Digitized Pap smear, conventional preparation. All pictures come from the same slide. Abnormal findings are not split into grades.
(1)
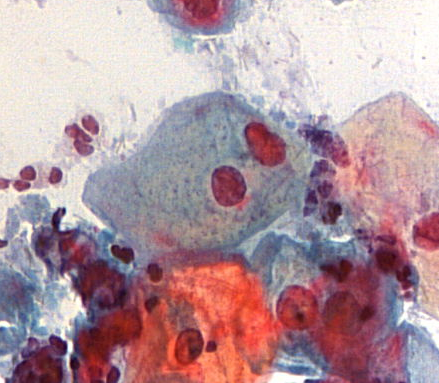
Screening result: normal, NILM
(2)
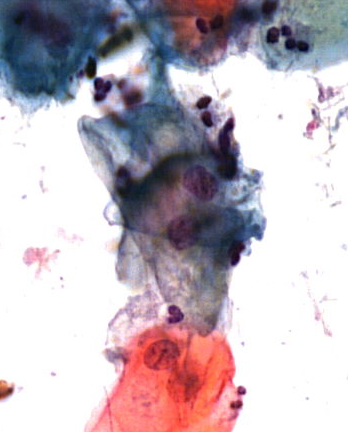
Screening result: normal, NILM
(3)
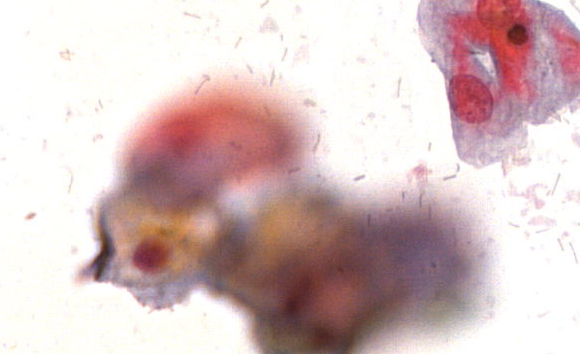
Screening result: unsuitable for assessment
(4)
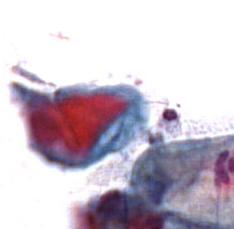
Screening result: abnormal cells (epithelial cell abnormality)
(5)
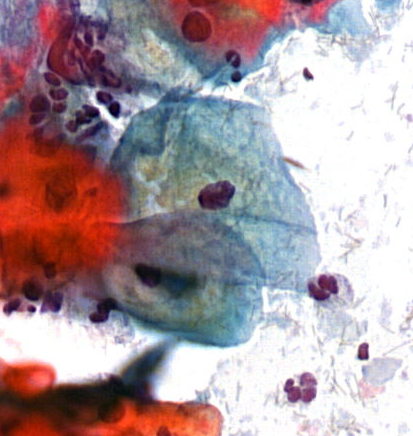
Screening result: normal, NILM
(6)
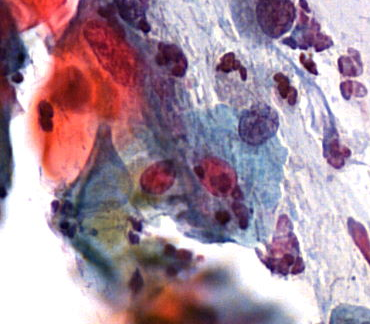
Screening result: normal, NILM
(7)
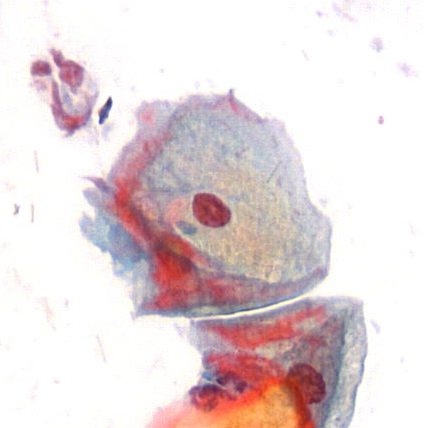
Screening result: normal, NILM
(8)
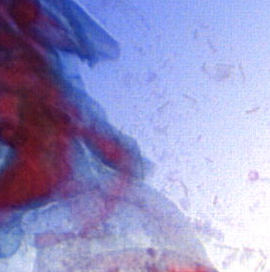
Screening result: unsuitable for assessment